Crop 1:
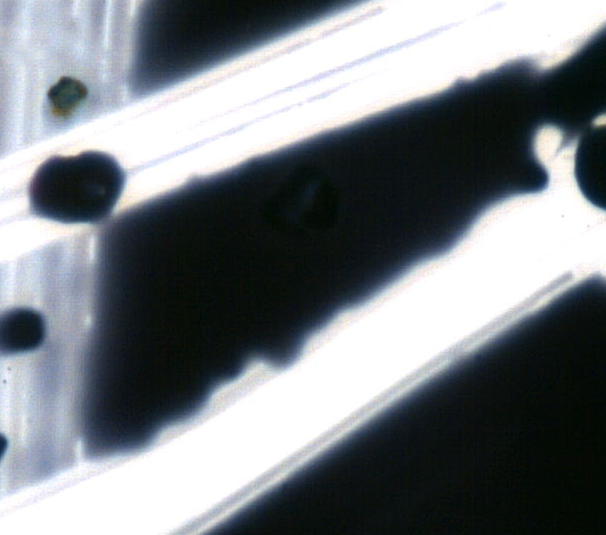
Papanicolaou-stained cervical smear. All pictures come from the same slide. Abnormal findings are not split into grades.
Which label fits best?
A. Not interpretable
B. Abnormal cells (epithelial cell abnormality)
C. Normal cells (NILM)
A. Not interpretable
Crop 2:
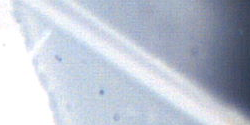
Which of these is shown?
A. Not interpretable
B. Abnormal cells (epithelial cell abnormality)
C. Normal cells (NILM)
A. Not interpretable
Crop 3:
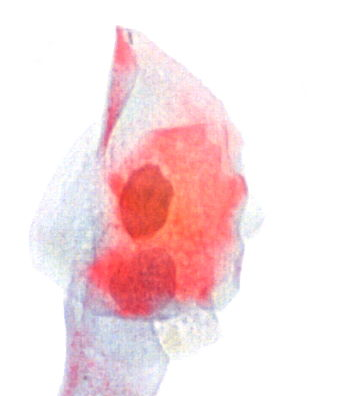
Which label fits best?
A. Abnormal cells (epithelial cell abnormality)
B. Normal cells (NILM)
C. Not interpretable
A. Abnormal cells (epithelial cell abnormality)